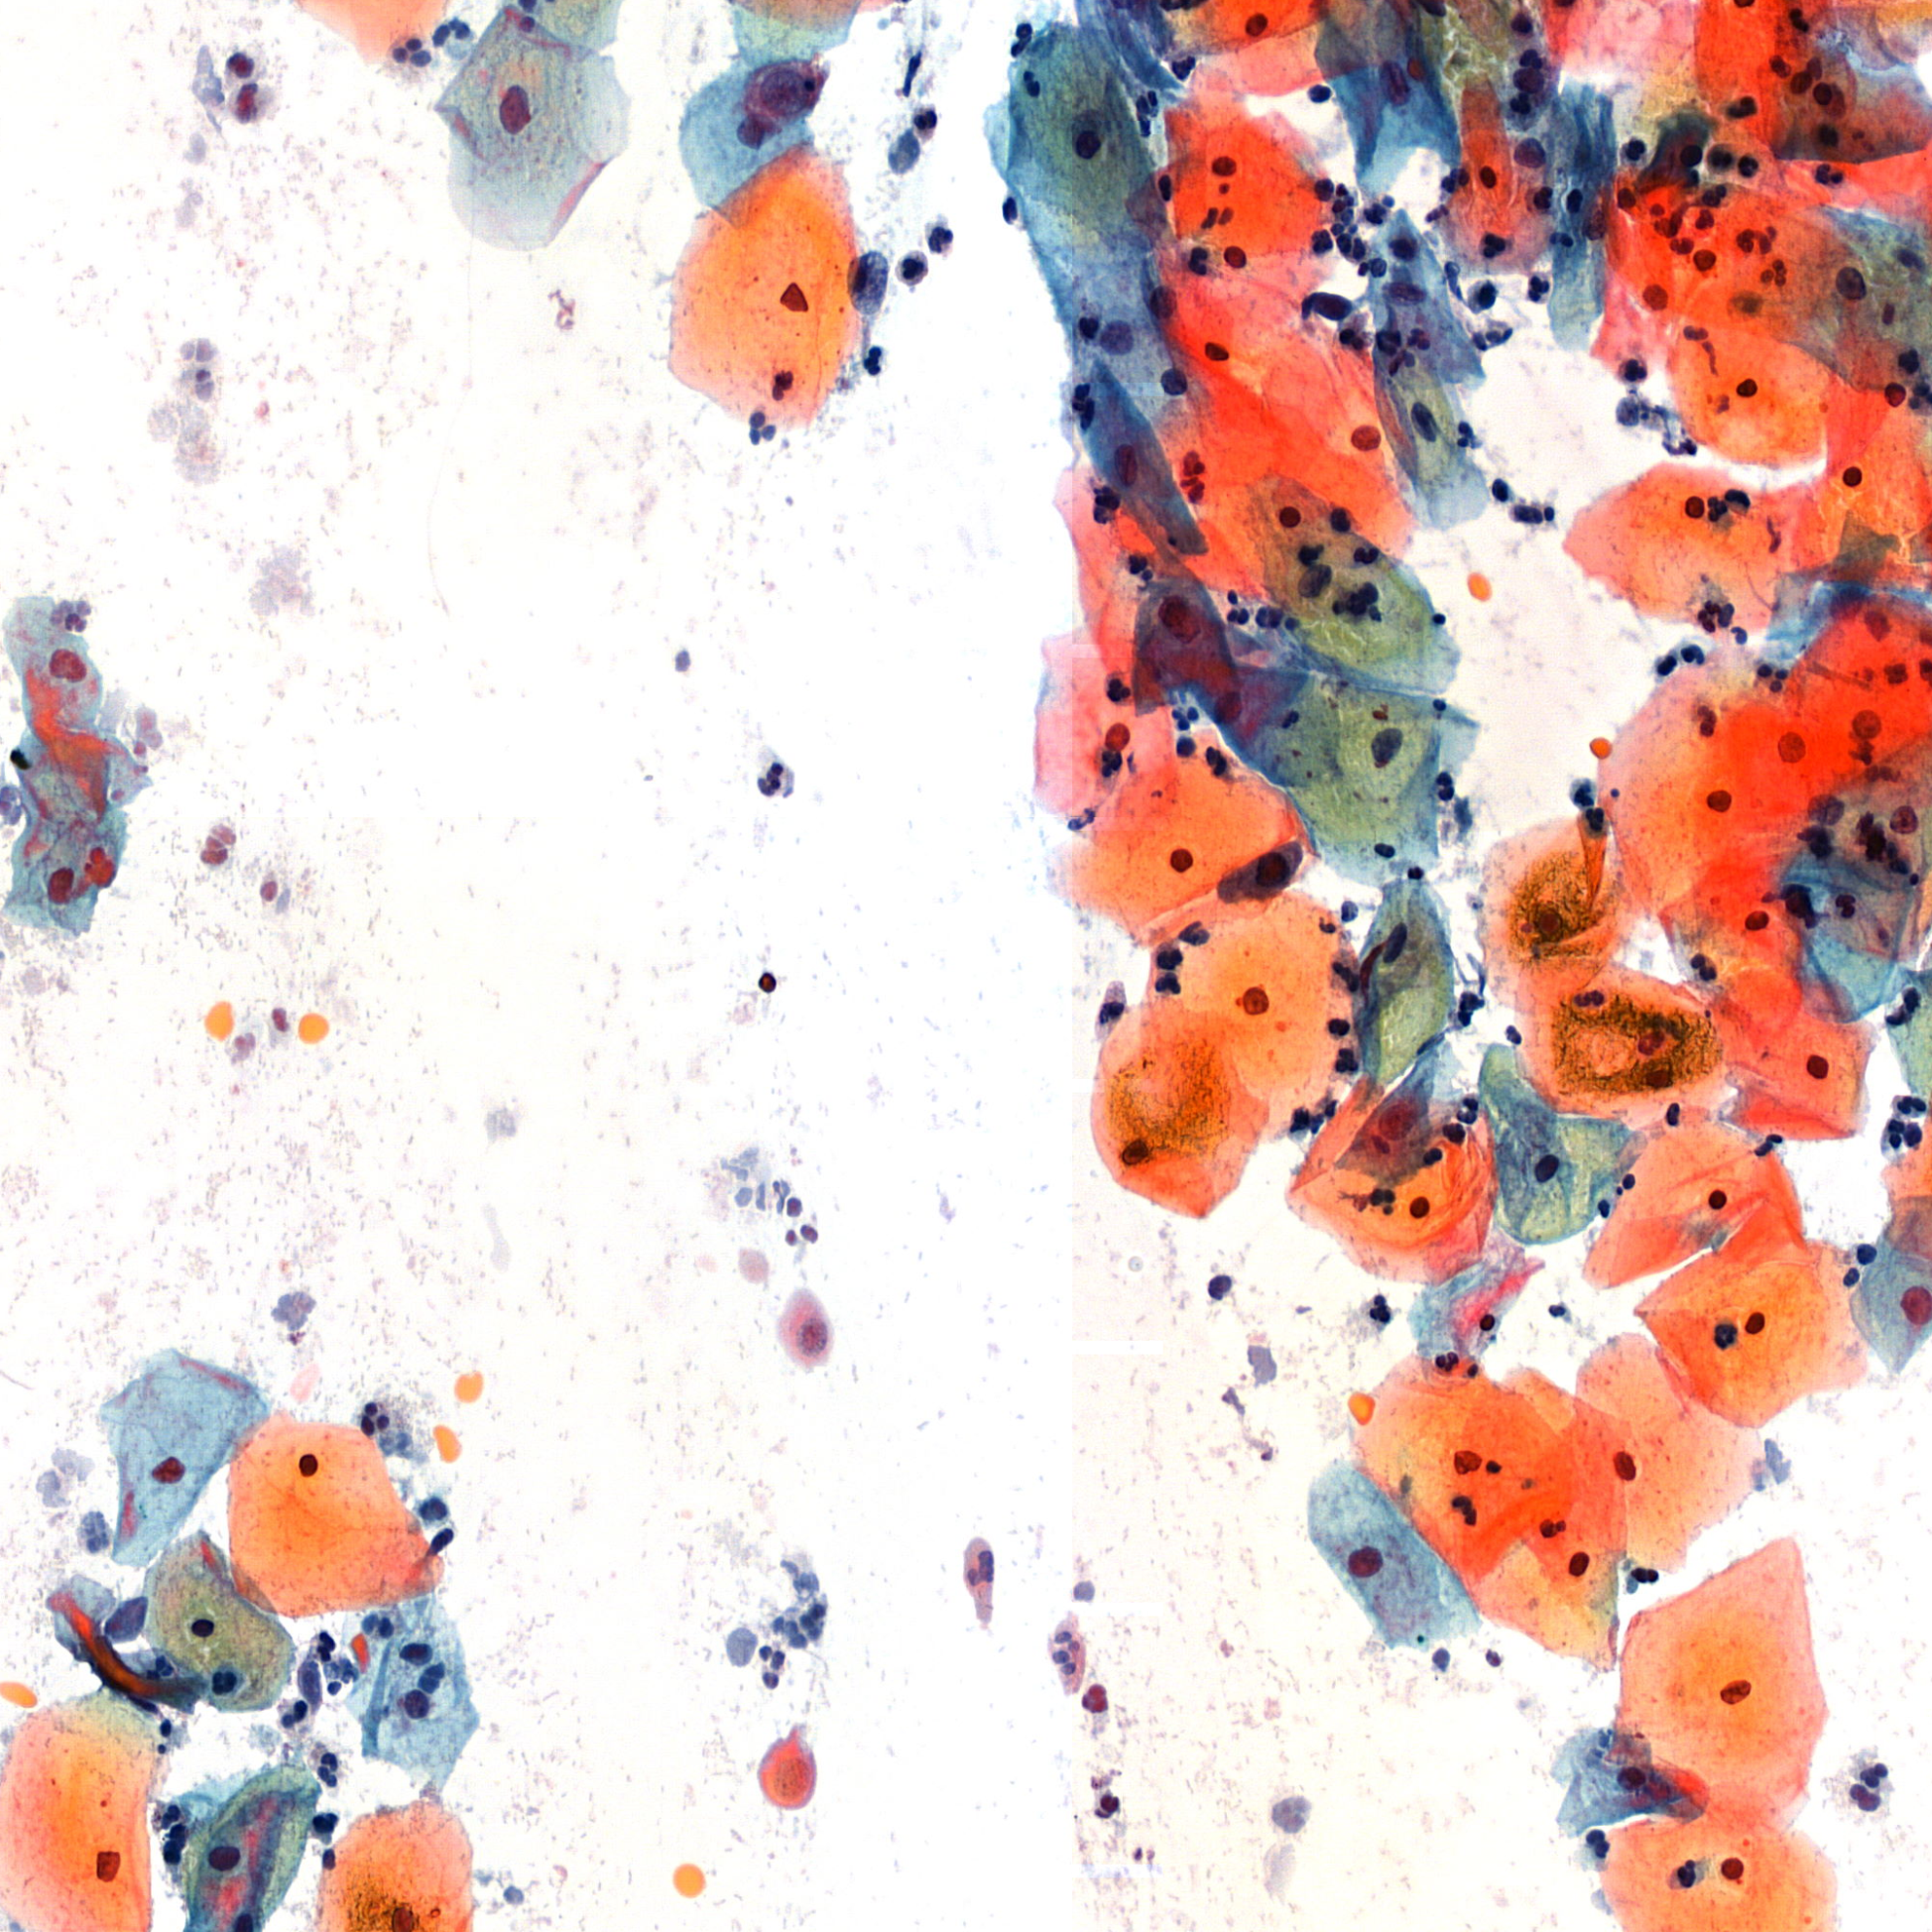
Digitized Pap smear, conventional preparation.
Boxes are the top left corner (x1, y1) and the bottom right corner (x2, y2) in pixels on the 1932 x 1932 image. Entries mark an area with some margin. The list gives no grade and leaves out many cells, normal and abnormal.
Negative for intraepithelial lesion or malignancy (NILM): x1=1225, y1=0, x2=1597, y2=176; x1=1689, y1=0, x2=1932, y2=261; x1=1700, y1=120, x2=1932, y2=497; x1=899, y1=0, x2=1306, y2=624; x1=1683, y1=666, x2=1931, y2=1114; x1=26, y1=1456, x2=381, y2=1799; x1=85, y1=1675, x2=410, y2=1931